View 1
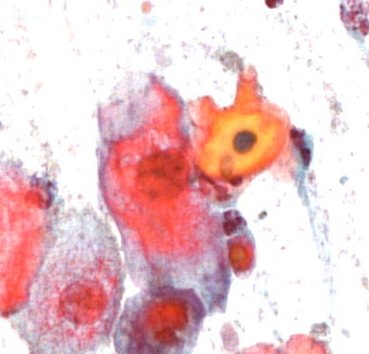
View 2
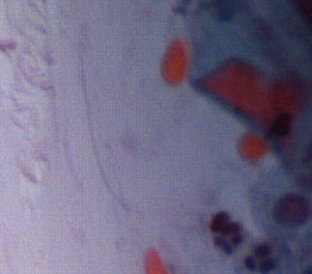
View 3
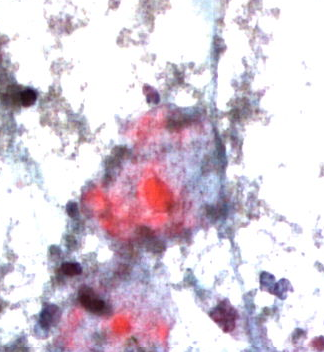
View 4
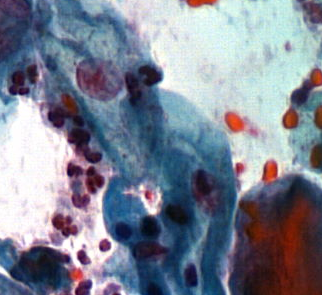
Digitized Pap smear, conventional preparation.
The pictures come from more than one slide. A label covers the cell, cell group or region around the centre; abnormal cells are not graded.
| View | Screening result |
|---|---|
| 1 | abnormal epithelial cells |
| 2 | not suitable for evaluation |
| 3 | not suitable for evaluation |
| 4 | abnormal epithelial cells |